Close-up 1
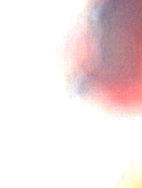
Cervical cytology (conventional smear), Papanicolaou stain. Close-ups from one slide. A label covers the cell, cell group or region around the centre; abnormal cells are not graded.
{"screening_result": "not interpretable"}
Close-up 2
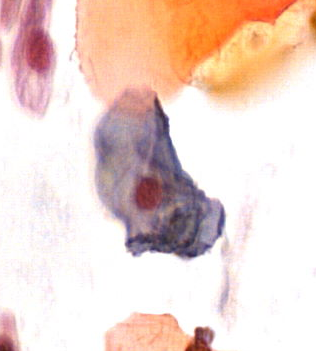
{"screening_result": "normal cells (NILM)"}
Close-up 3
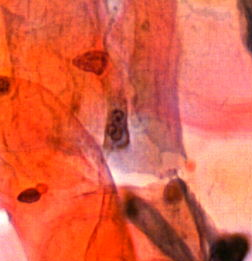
{"screening_result": "normal cells (NILM)"}